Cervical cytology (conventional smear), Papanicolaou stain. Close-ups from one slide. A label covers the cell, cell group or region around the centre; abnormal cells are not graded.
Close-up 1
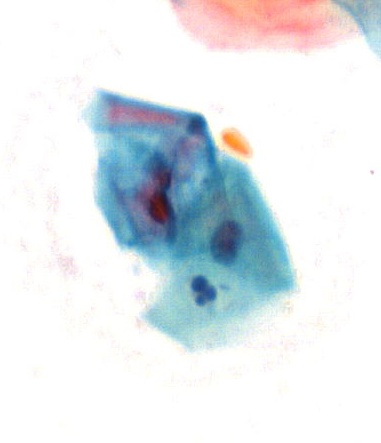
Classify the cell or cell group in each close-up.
Read as normal cells (NILM).
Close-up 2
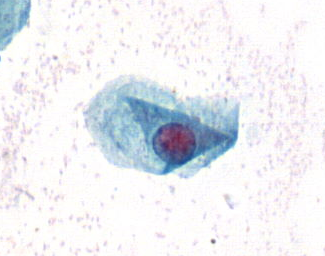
Interpretation: normal cells (NILM).
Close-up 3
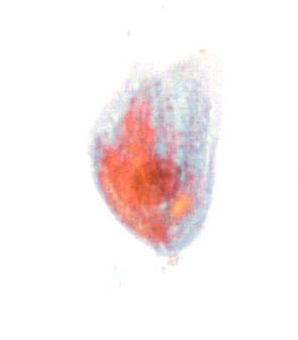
Unsuitable for assessment.
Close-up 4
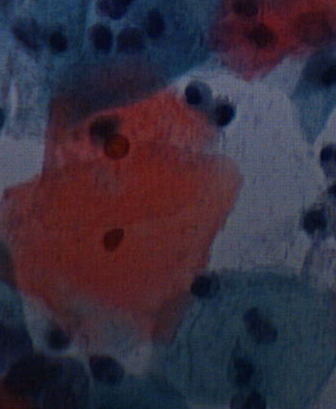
Classified as normal cells (NILM).
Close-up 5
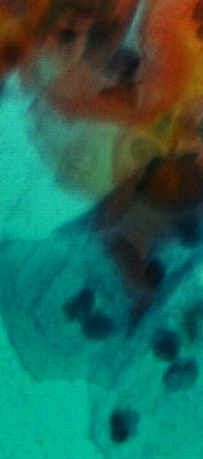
Normal cells (NILM).
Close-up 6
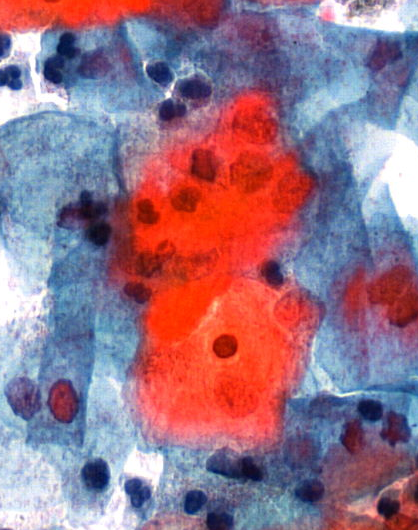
Normal cells (NILM).
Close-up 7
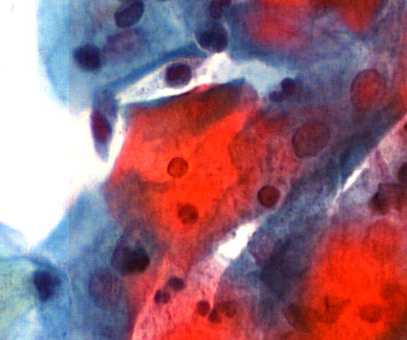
Classified as normal cells (NILM).
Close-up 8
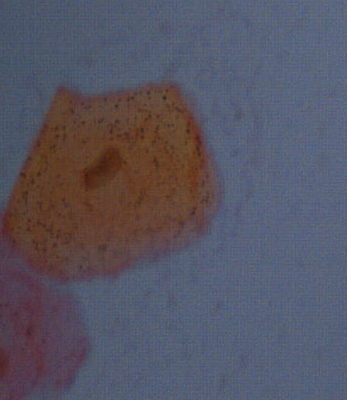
Read as normal cells (NILM).